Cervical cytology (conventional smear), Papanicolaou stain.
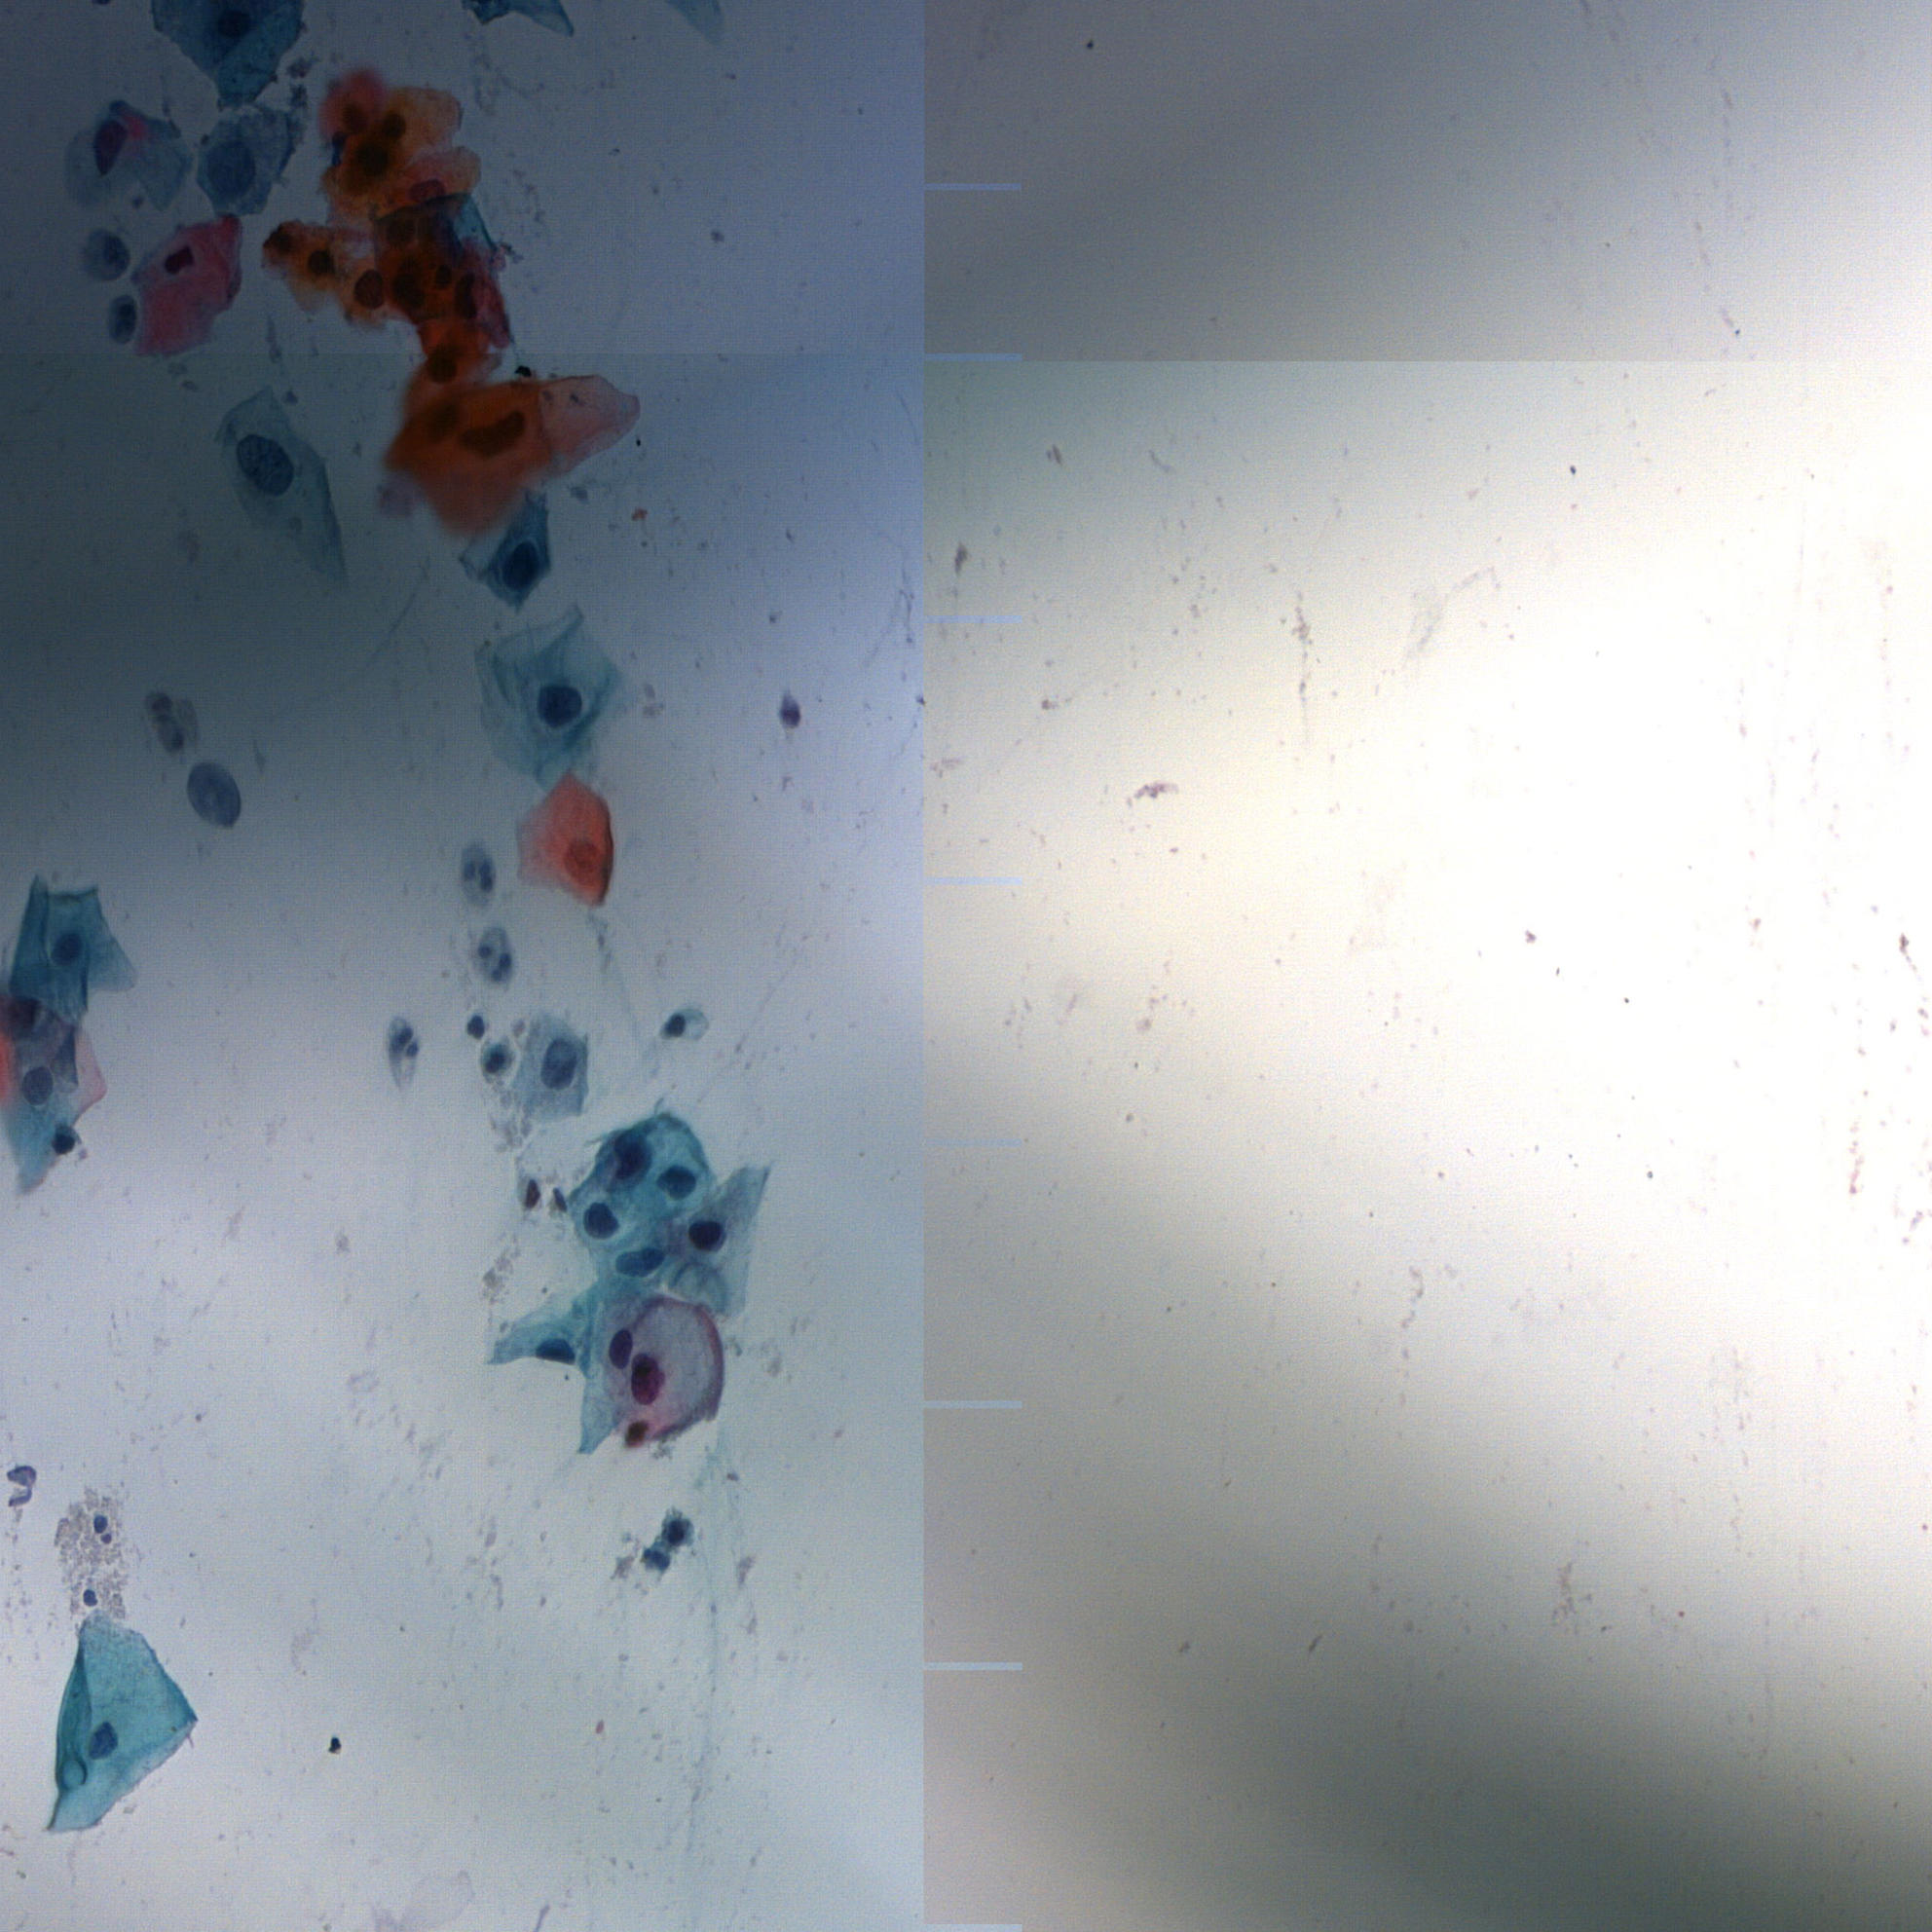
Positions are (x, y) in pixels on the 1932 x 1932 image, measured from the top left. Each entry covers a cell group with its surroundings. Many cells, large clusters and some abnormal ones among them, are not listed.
Abnormal cells (epithelial cell abnormality) at (262, 349)
Negative for intraepithelial lesion or malignancy (NILM) at (552, 719)
Negative for intraepithelial lesion or malignancy (NILM) at (57, 966)
Negative for intraepithelial lesion or malignancy (NILM) at (114, 1719)